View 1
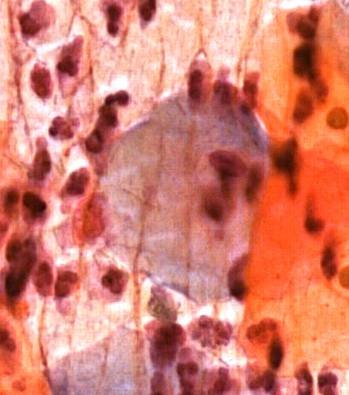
Papanicolaou-stained cervical smear.
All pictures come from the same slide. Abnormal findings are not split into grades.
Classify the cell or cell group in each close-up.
Read as unsuitable for assessment.
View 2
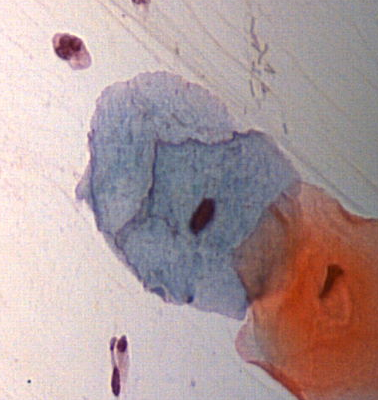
Interpretation: negative for intraepithelial lesion or malignancy (NILM).
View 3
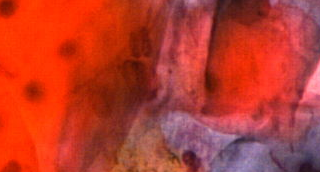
Unsuitable for assessment.
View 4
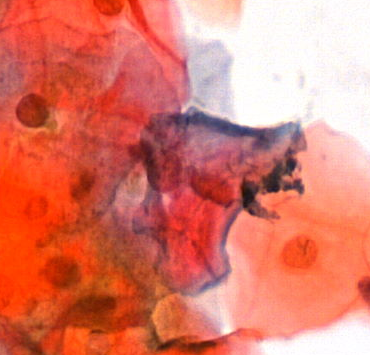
Seen here: negative for intraepithelial lesion or malignancy (NILM).
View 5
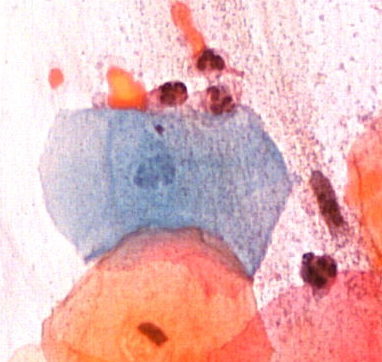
Classified as negative for intraepithelial lesion or malignancy (NILM).